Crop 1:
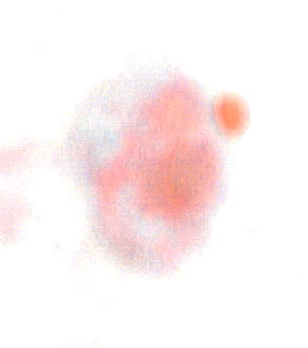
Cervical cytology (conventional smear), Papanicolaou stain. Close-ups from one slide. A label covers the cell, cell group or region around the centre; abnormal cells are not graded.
Classified as not suitable for evaluation.
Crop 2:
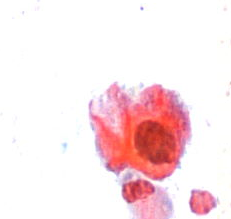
Interpretation: no epithelial abnormality (NILM).
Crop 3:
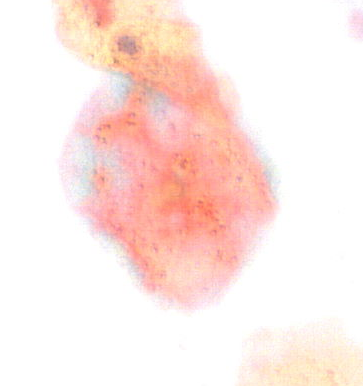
Read as not suitable for evaluation.
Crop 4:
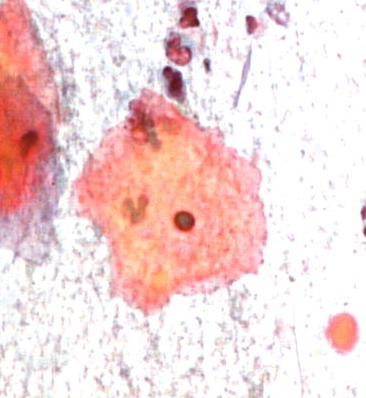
Seen here: no epithelial abnormality (NILM).
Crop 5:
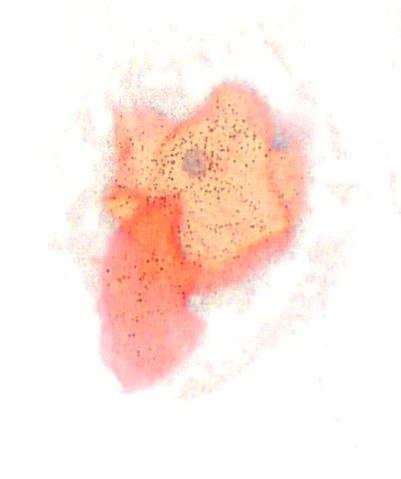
Interpretation: not suitable for evaluation.